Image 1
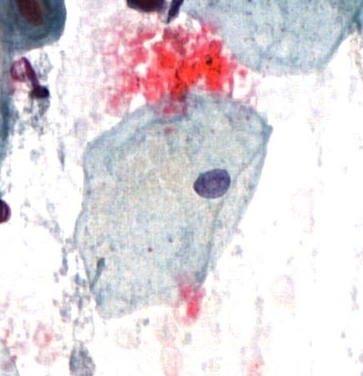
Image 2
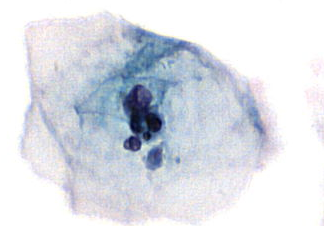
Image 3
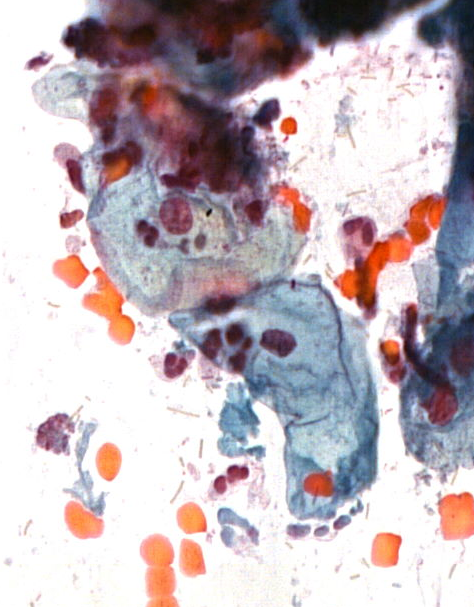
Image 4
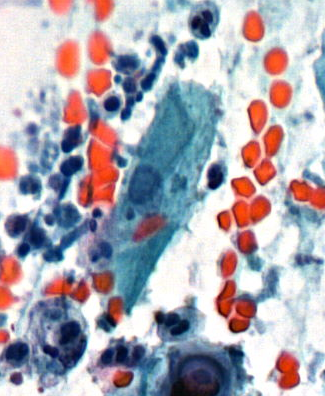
Papanicolaou-stained cervical smear.
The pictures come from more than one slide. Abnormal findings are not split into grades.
Image 1: normal, NILM
Image 2: normal, NILM
Image 3: normal, NILM
Image 4: normal, NILM